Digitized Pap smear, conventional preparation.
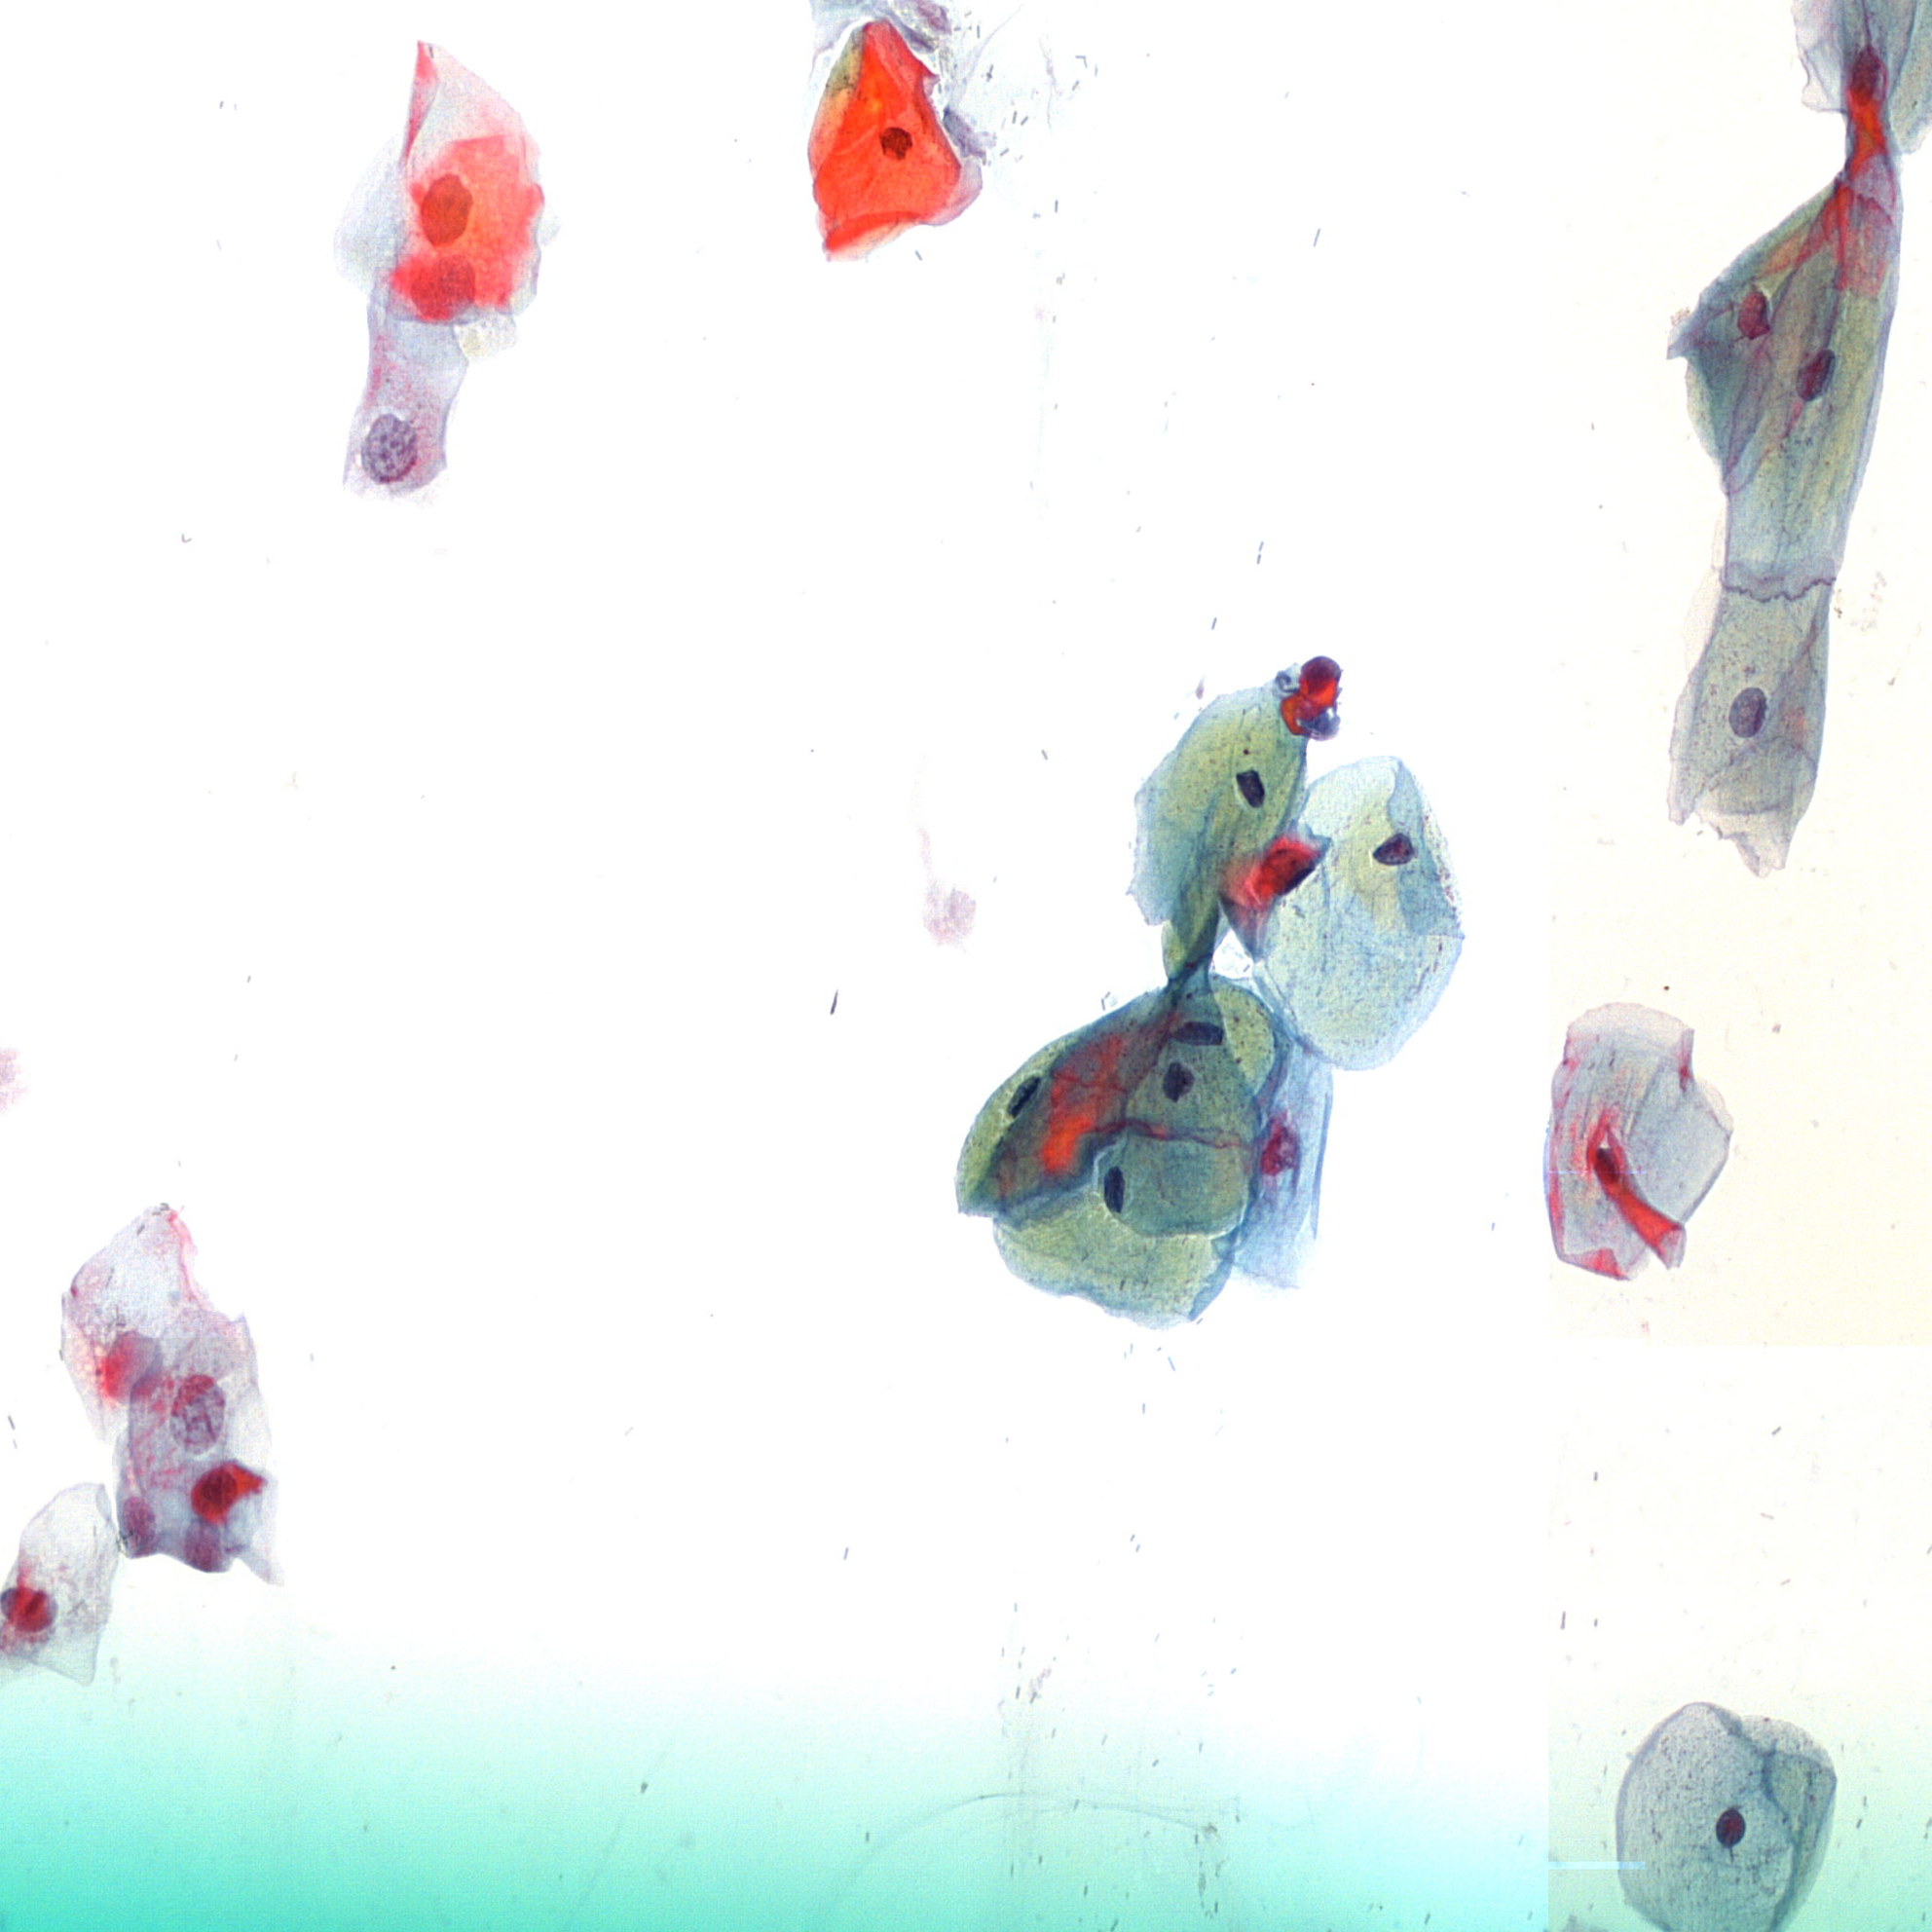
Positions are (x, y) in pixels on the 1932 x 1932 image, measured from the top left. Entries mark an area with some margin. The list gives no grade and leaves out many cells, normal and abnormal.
Abnormal cells (epithelial cell abnormality): (473, 206)
Normal cells (NILM): (889, 170); (1765, 324); (1630, 1169); (1740, 1789)